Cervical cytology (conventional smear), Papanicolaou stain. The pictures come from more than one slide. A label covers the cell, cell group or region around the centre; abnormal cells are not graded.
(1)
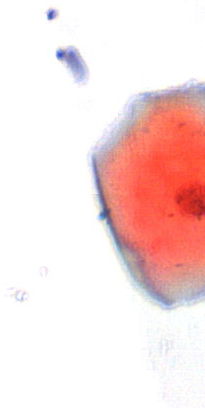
Classified as not interpretable.
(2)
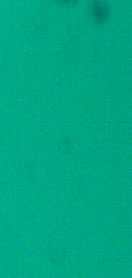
Seen here: not interpretable.
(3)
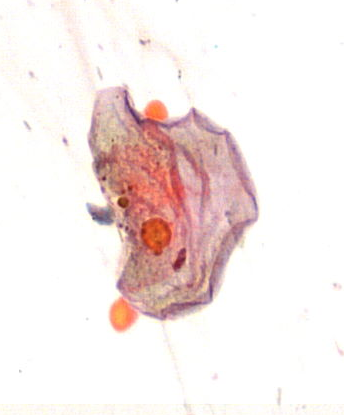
Interpretation: no epithelial abnormality (NILM).
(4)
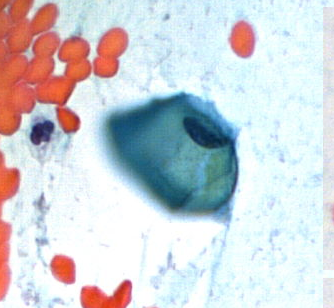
Classified as no epithelial abnormality (NILM).